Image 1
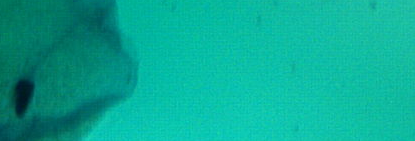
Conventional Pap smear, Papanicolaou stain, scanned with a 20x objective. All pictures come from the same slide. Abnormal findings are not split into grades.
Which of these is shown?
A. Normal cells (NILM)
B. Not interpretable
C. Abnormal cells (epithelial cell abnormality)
B. Not interpretable
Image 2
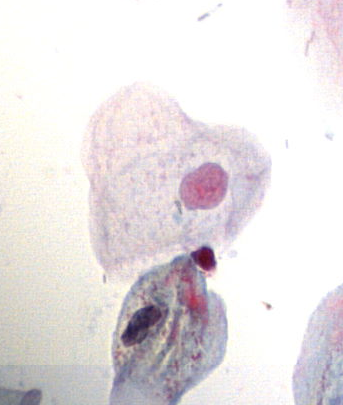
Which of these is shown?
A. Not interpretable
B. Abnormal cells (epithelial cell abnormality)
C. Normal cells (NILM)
C. Normal cells (NILM)